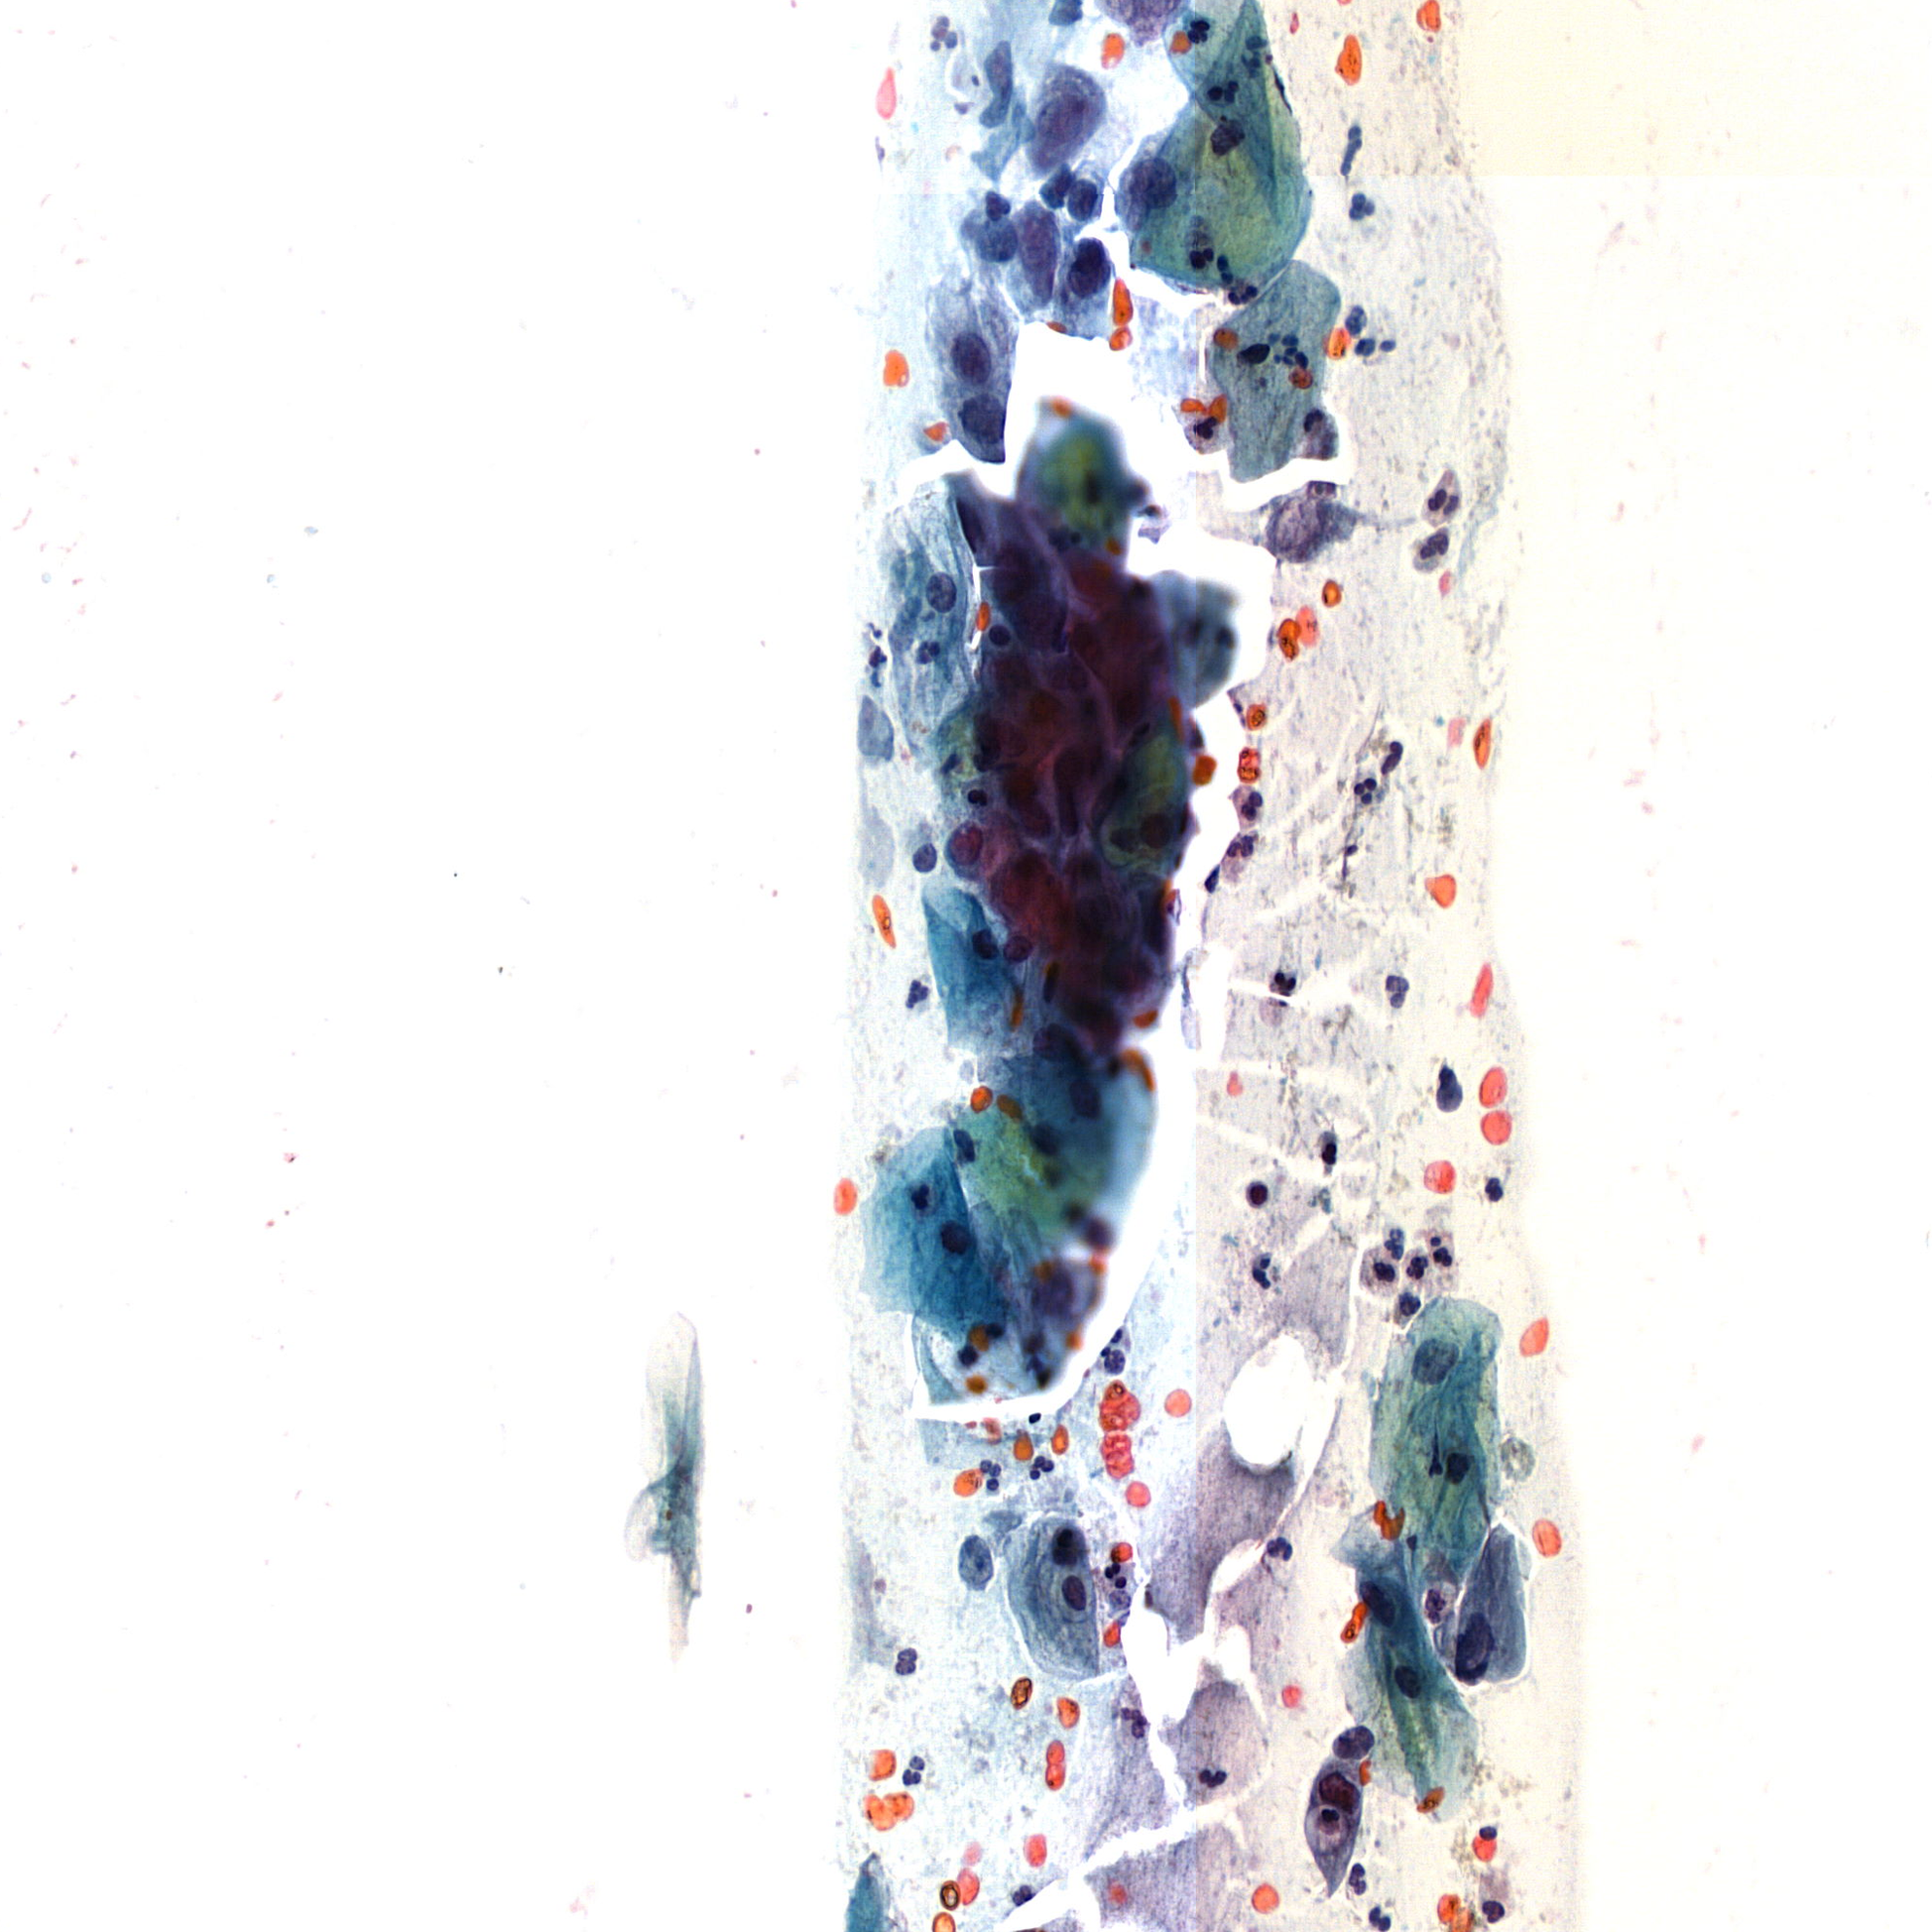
Digitized Pap smear, conventional preparation.
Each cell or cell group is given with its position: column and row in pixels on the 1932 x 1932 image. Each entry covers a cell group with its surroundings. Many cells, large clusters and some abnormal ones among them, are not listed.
Epithelial cell abnormality at column 969, row 366
Negative for intraepithelial lesion or malignancy (NILM) at column 1004, row 1222
Negative for intraepithelial lesion or malignancy (NILM) at column 1049, row 1615
Epithelial cell abnormality at column 1229, row 1740